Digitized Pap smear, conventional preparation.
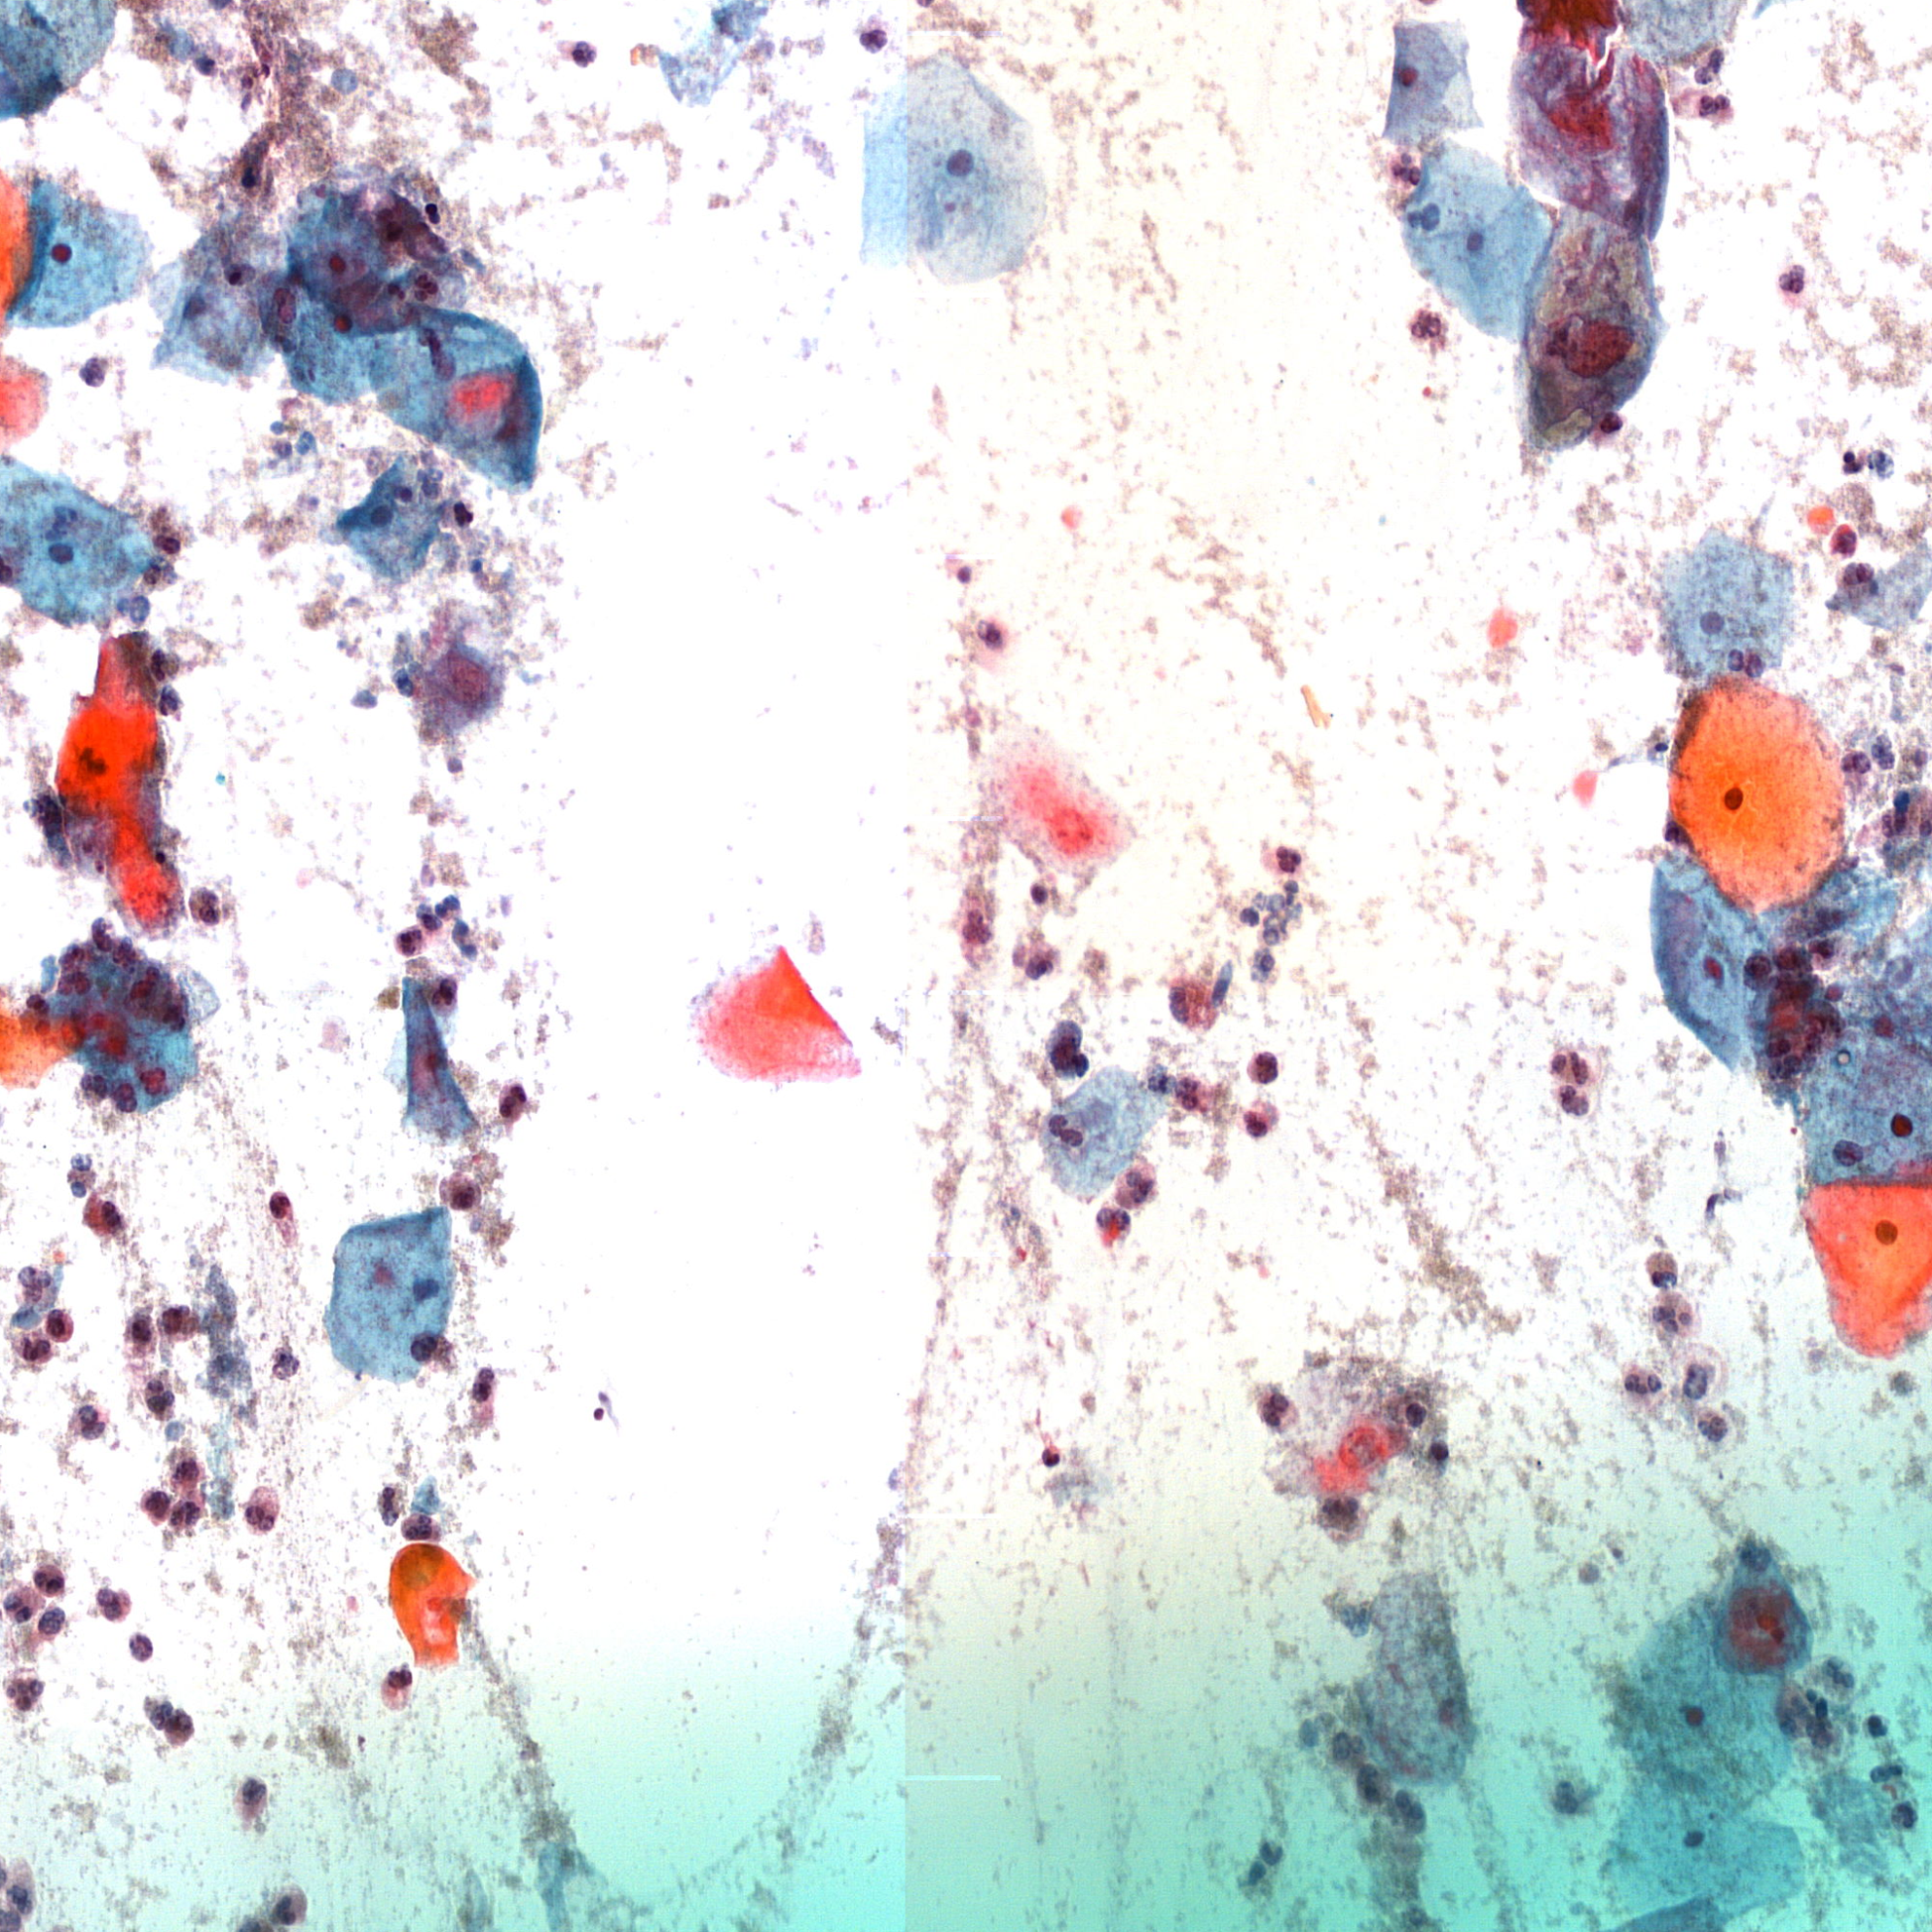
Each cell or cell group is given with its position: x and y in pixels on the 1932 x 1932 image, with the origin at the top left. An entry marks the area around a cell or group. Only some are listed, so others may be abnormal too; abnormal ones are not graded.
Normal cells (NILM) at x=391, y=523
Normal cells (NILM) at x=100, y=543
Normal cells (NILM) at x=112, y=784
Normal cells (NILM) at x=1052, y=815
Normal cells (NILM) at x=390, y=1296
Normal cells (NILM) at x=431, y=1589